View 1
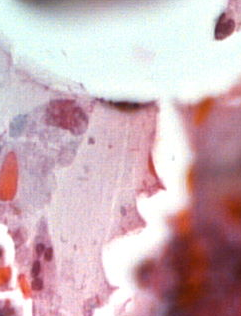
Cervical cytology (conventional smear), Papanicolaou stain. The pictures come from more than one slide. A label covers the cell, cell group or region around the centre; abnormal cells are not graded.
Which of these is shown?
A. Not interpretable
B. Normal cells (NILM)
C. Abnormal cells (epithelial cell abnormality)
A. Not interpretable
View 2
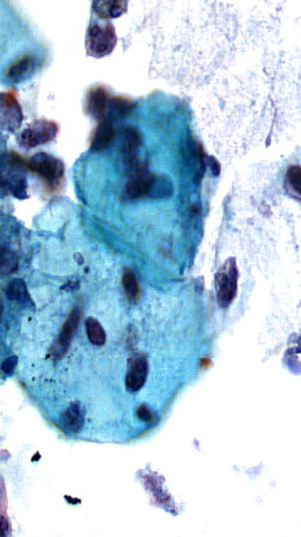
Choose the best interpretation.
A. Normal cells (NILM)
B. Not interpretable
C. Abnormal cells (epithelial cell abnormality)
A. Normal cells (NILM)
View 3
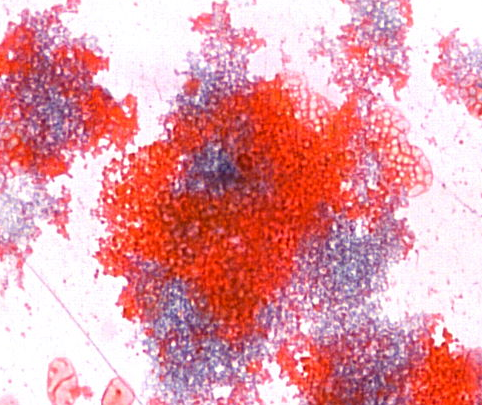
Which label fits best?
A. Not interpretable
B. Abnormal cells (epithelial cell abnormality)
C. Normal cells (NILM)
A. Not interpretable